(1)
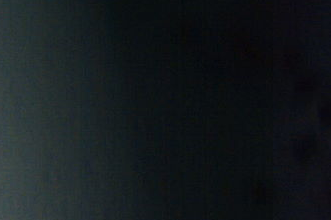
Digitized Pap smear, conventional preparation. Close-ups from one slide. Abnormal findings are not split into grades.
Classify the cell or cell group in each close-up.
Not suitable for evaluation.
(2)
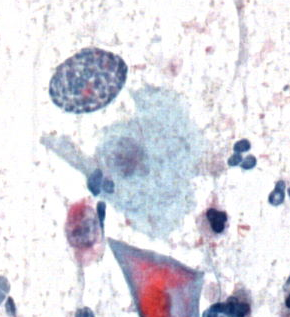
Not suitable for evaluation.
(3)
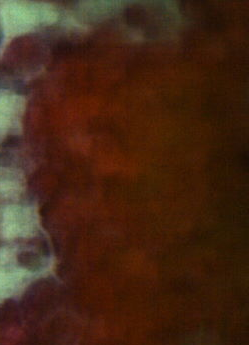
Interpretation: not suitable for evaluation.
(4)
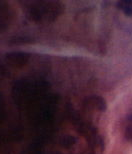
Seen here: not suitable for evaluation.
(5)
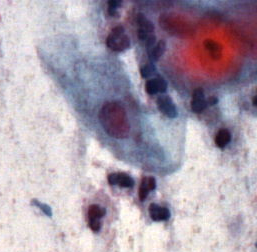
Interpretation: abnormal cells (epithelial cell abnormality).
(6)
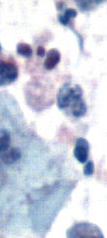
Not suitable for evaluation.
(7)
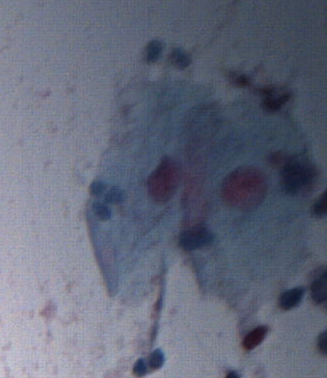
Read as not suitable for evaluation.
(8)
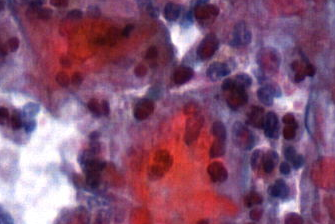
Seen here: not suitable for evaluation.